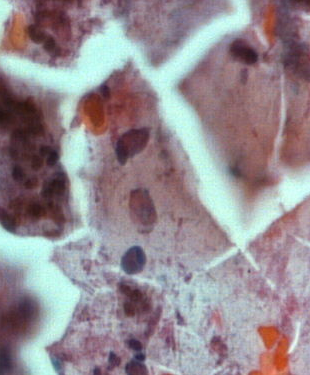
Cervical cytology (conventional smear), Papanicolaou stain.
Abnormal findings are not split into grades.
Interpretation: not interpretable.